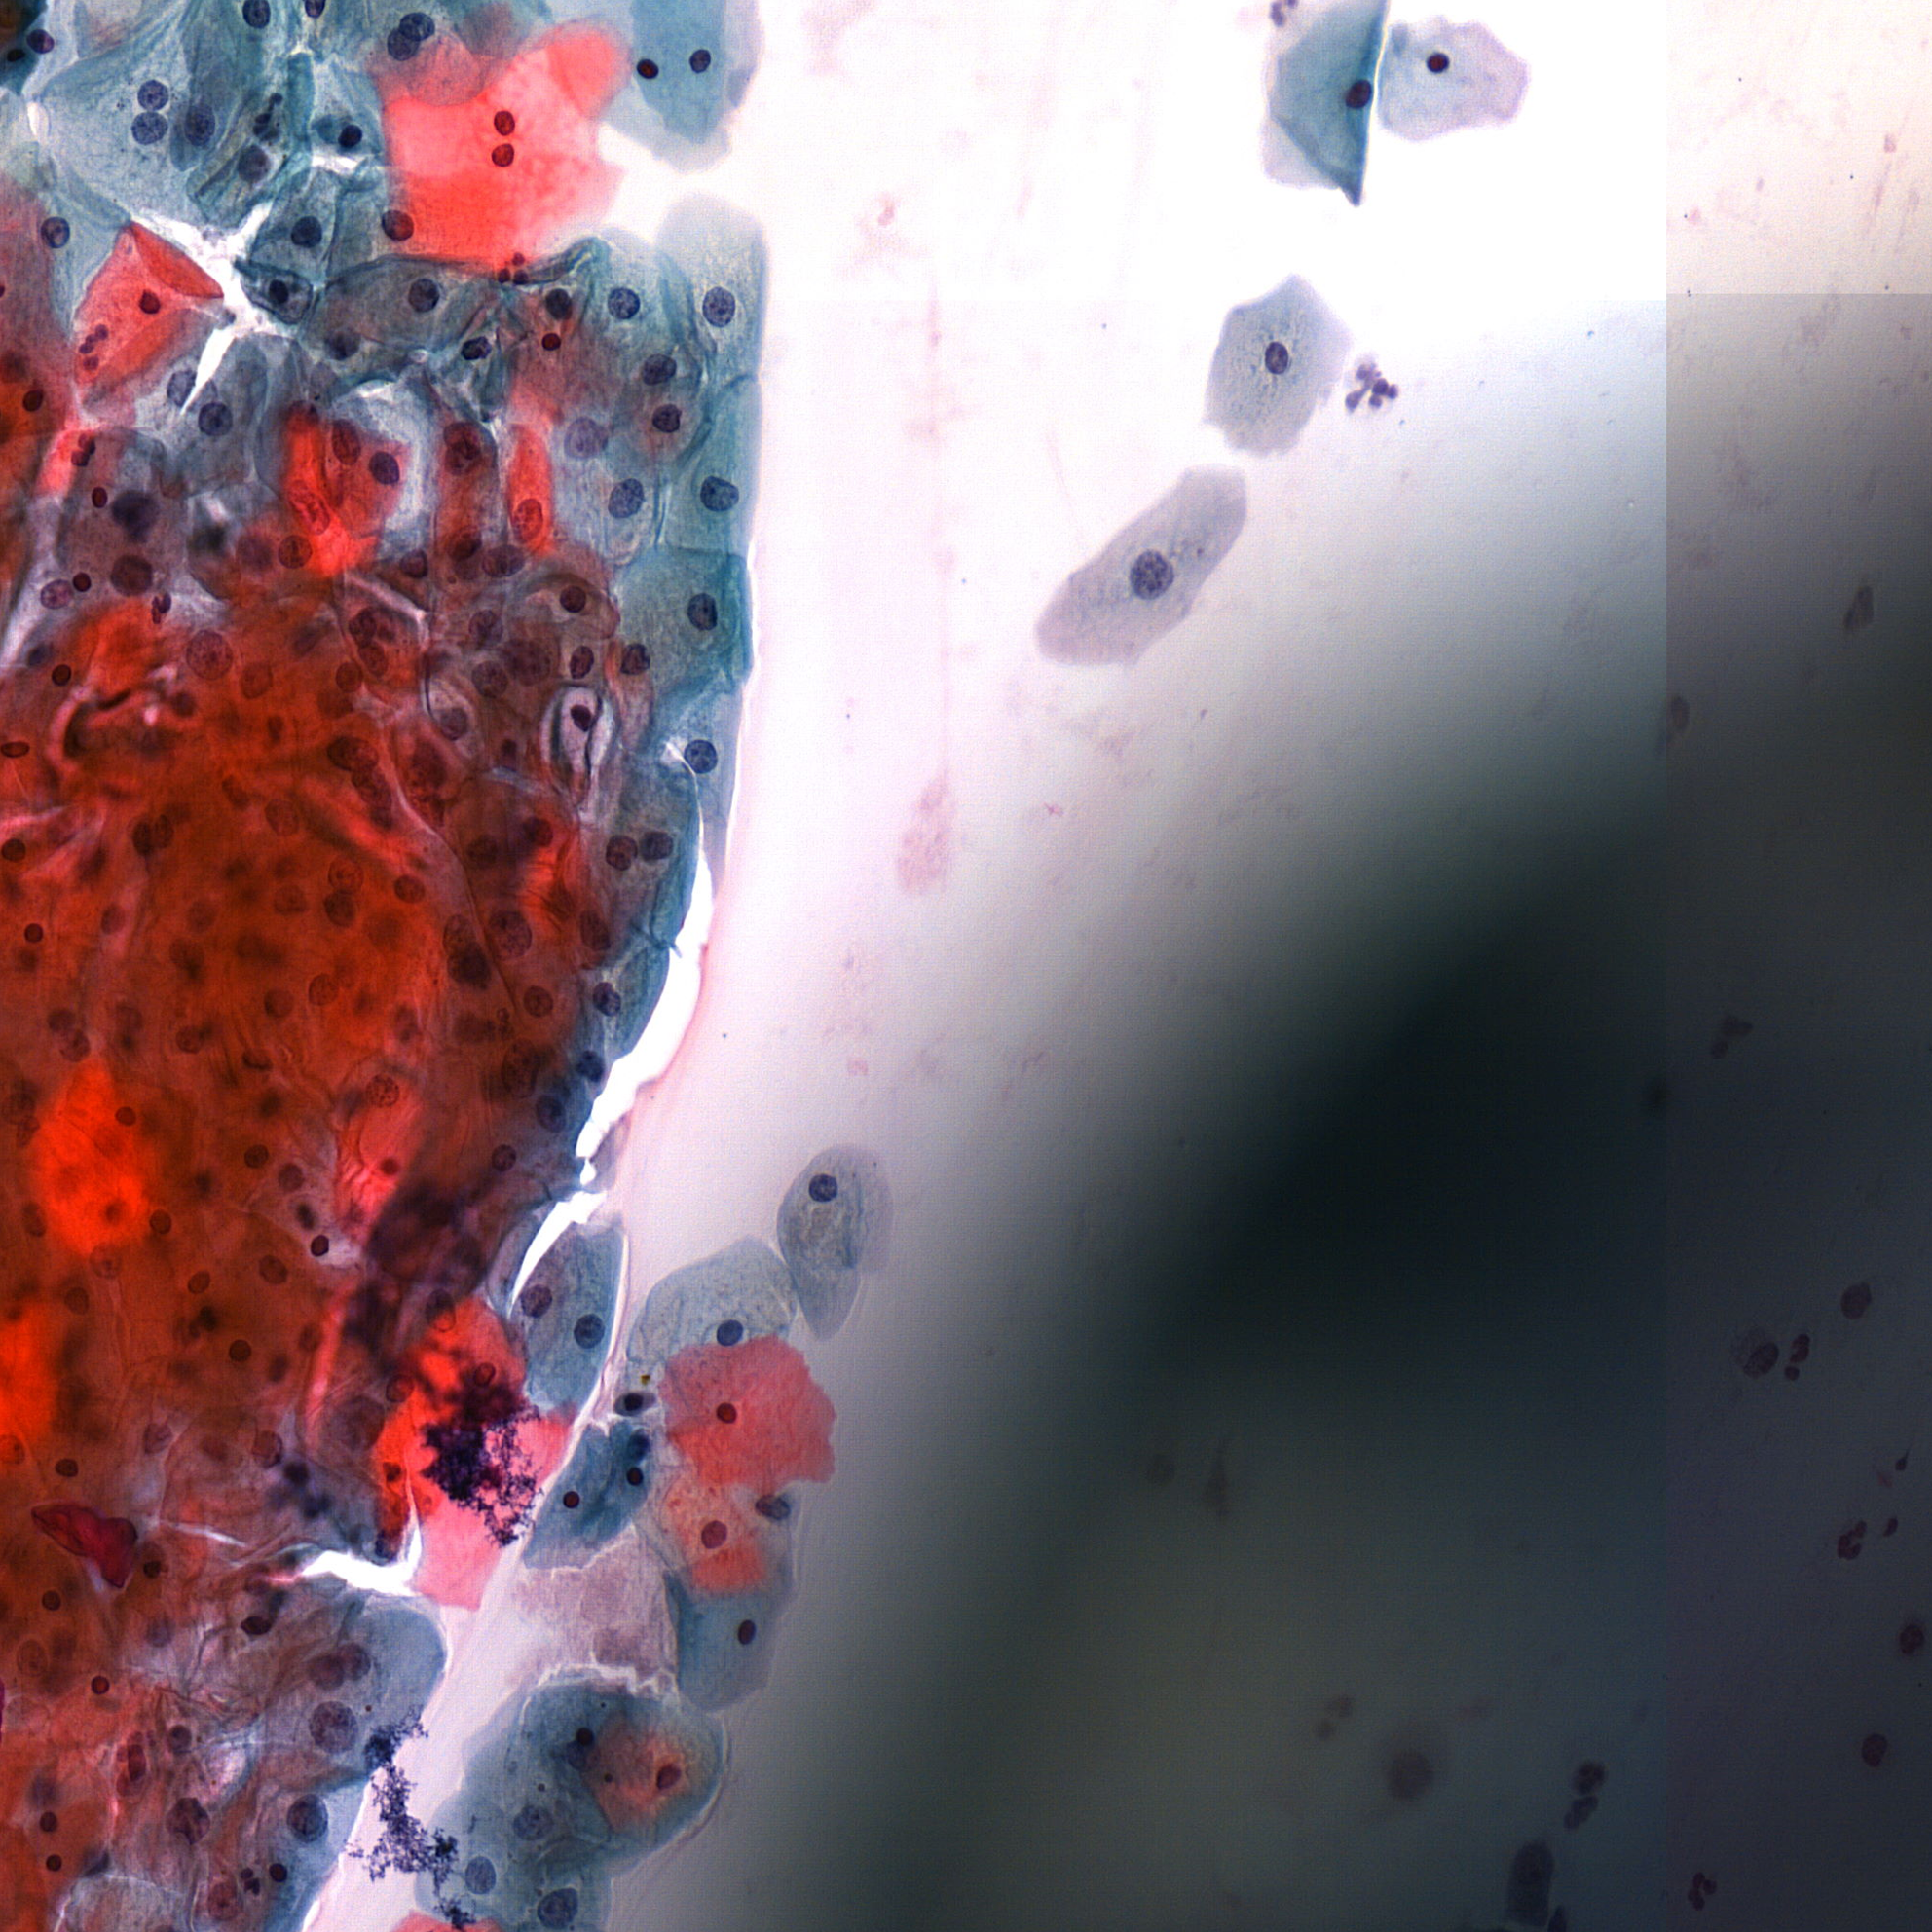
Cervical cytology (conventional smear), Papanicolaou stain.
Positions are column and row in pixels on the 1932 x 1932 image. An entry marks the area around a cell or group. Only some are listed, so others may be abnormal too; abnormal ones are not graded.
Negative for intraepithelial lesion or malignancy (NILM) at column 217, row 59
Abnormal cells (epithelial cell abnormality) at column 324, row 501
Negative for intraepithelial lesion or malignancy (NILM) at column 810, row 1435